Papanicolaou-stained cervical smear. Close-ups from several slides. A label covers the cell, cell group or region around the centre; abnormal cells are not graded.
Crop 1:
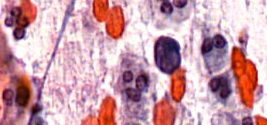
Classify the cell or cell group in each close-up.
Read as unsuitable for assessment.
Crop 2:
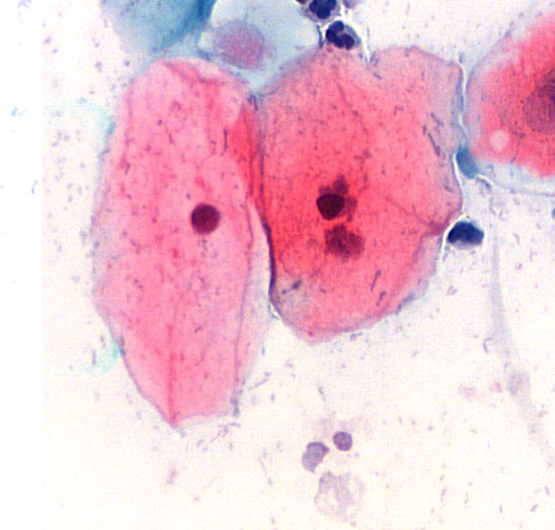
Seen here: normal cells (NILM).
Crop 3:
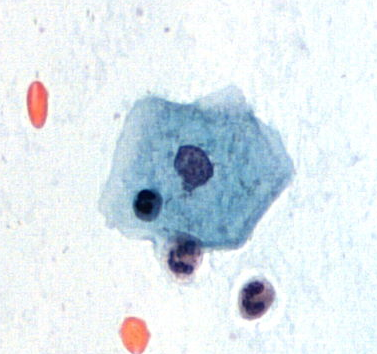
Interpretation: abnormal cells (epithelial cell abnormality).
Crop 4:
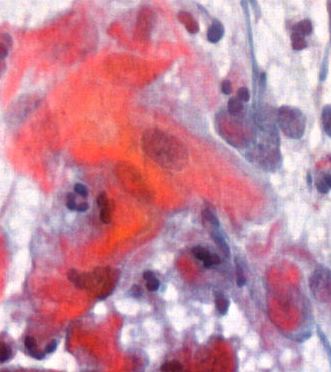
Abnormal cells (epithelial cell abnormality).
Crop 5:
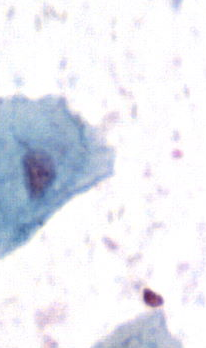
Interpretation: normal cells (NILM).